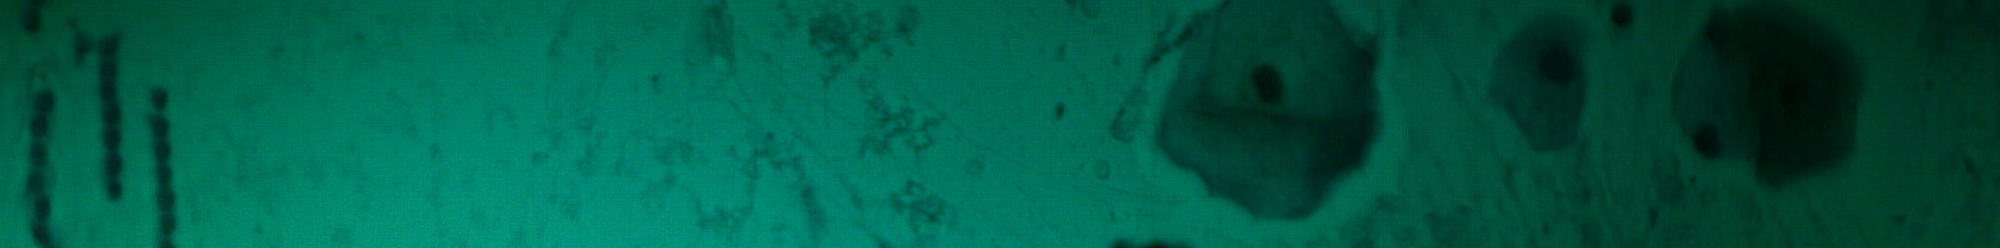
Papanicolaou-stained cervical smear.
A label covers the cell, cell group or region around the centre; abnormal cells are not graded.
Screening result: not suitable for evaluation